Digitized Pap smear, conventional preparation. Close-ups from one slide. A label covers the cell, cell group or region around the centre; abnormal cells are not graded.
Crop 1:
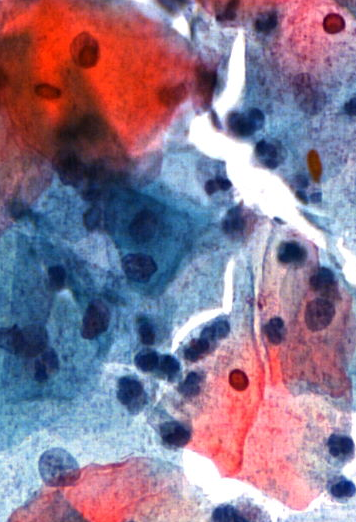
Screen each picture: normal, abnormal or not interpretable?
Classified as no epithelial abnormality (NILM).
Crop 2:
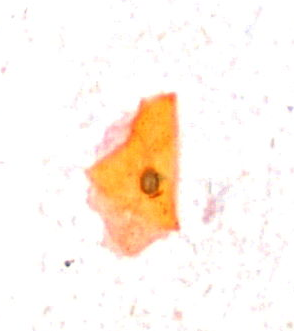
Classified as no epithelial abnormality (NILM).
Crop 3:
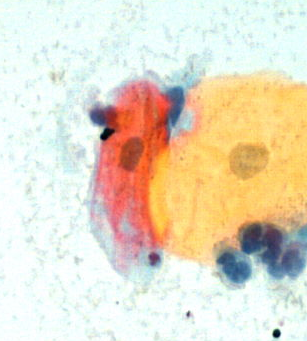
Read as no epithelial abnormality (NILM).
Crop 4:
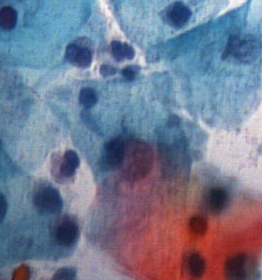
Seen here: no epithelial abnormality (NILM).